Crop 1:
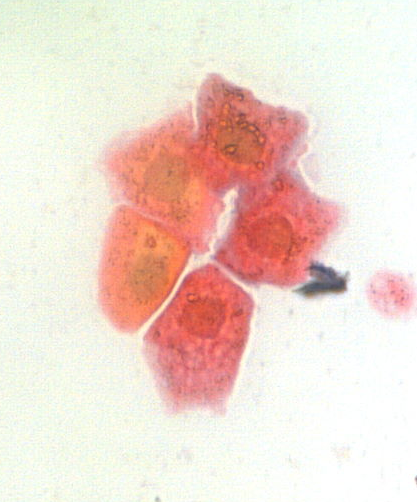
Cervical cytology (conventional smear), Papanicolaou stain.
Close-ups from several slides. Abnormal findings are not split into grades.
Abnormal cells (epithelial cell abnormality).
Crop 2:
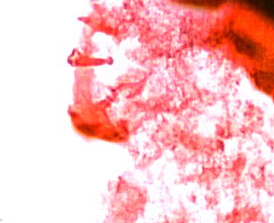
Classified as not interpretable.